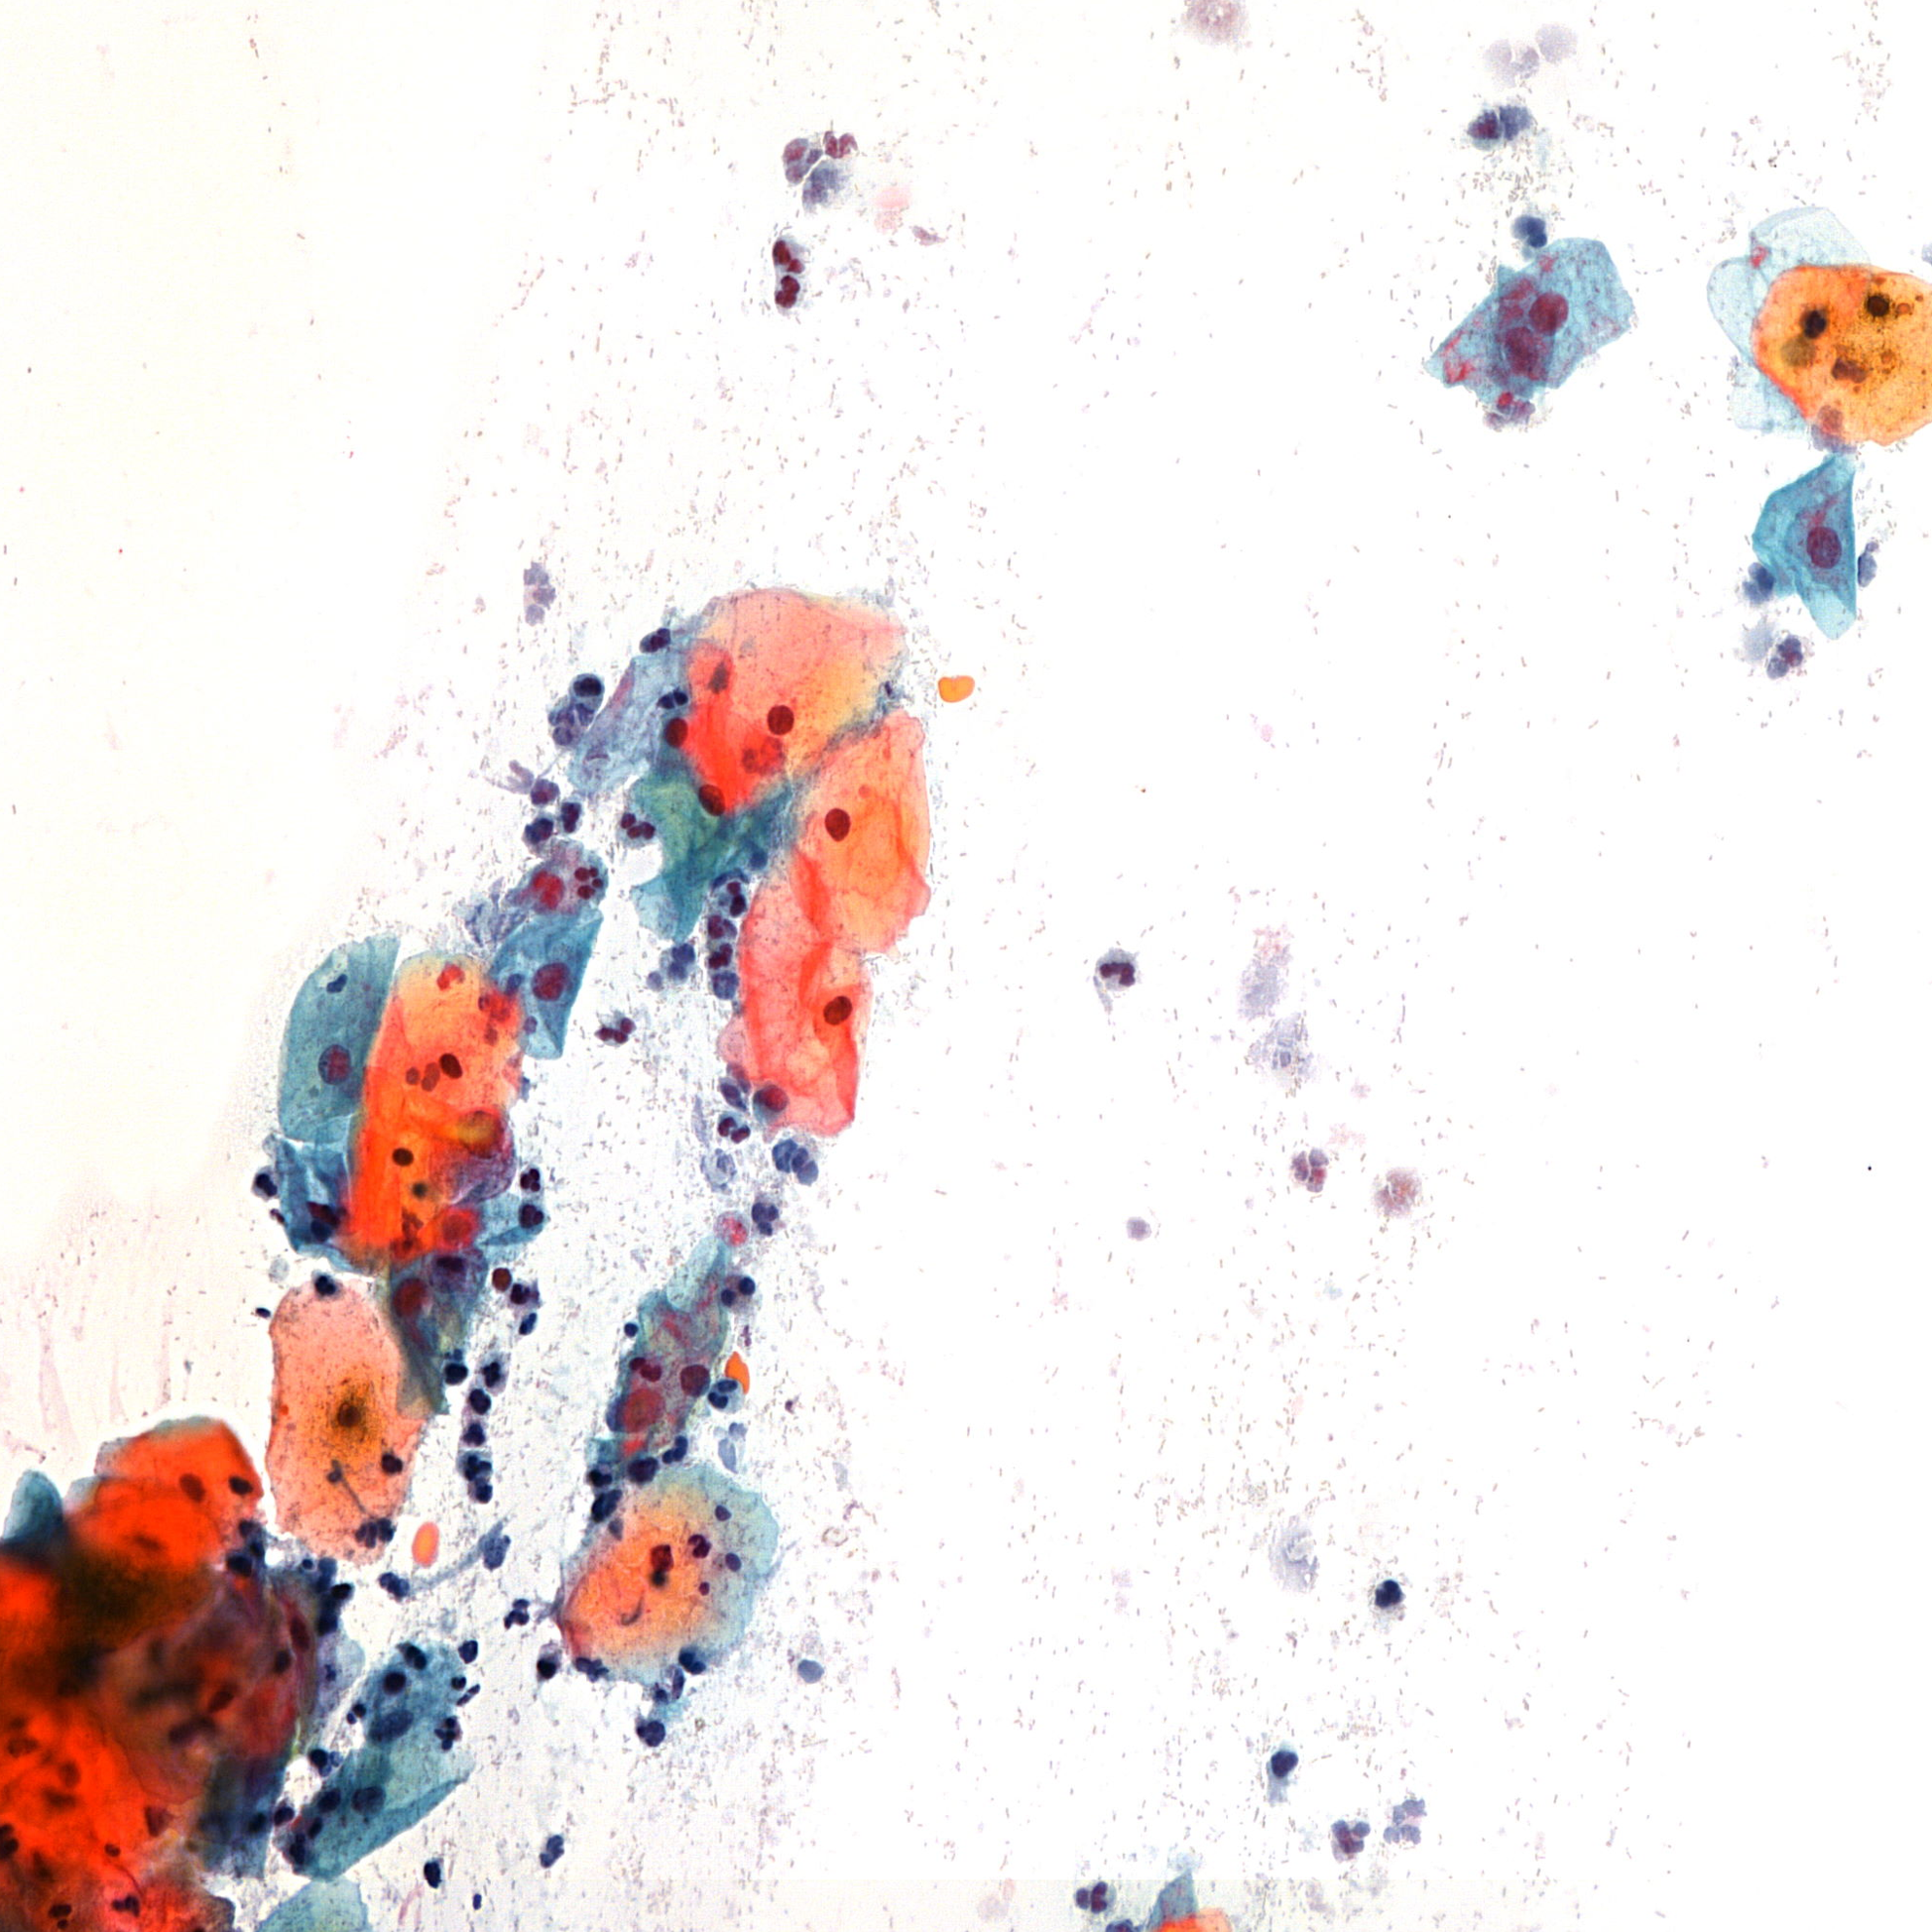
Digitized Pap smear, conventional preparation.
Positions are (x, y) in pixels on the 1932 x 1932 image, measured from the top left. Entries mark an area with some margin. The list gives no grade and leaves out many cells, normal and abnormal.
- (1534, 324): abnormal epithelial cells
- (1828, 543): no epithelial abnormality (NILM)
- (539, 951): no epithelial abnormality (NILM)
- (338, 1082): no epithelial abnormality (NILM)